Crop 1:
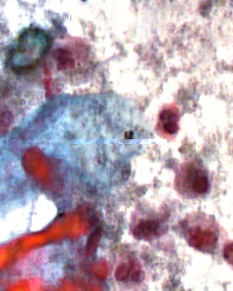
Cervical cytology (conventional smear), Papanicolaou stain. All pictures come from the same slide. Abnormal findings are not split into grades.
Interpretation: negative for intraepithelial lesion or malignancy (NILM).
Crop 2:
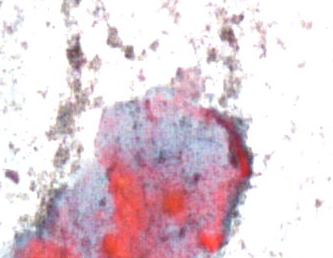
Interpretation: not interpretable.
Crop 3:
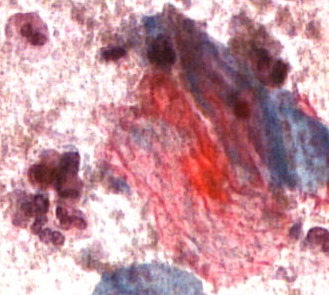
Seen here: not interpretable.
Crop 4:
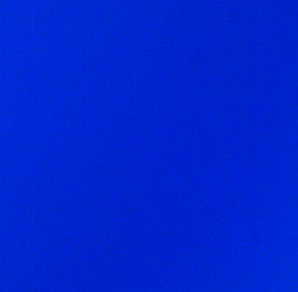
Not interpretable.
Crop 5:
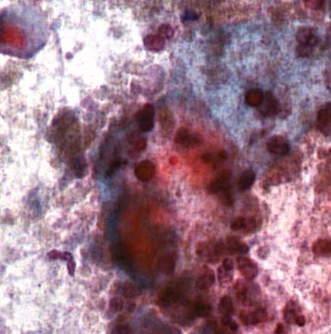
Not interpretable.
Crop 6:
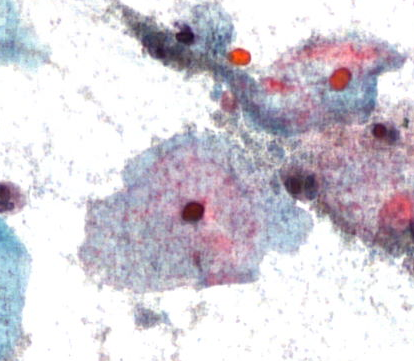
Negative for intraepithelial lesion or malignancy (NILM).
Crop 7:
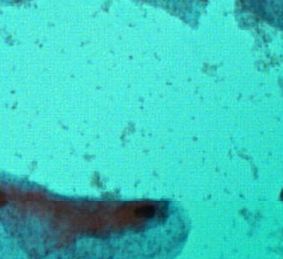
Seen here: not interpretable.
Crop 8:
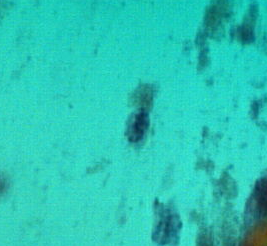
Read as not interpretable.